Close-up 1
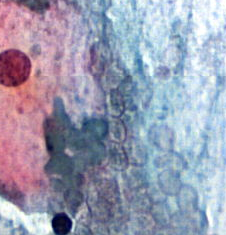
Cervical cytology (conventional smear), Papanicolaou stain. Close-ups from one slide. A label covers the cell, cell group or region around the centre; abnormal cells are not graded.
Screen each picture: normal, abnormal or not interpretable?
Interpretation: not suitable for evaluation.
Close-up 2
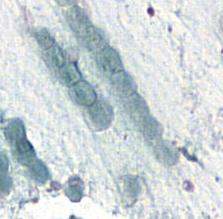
Seen here: not suitable for evaluation.
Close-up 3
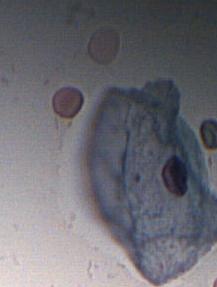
Seen here: not suitable for evaluation.
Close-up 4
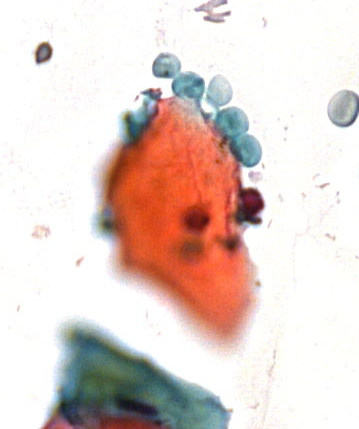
Not suitable for evaluation.
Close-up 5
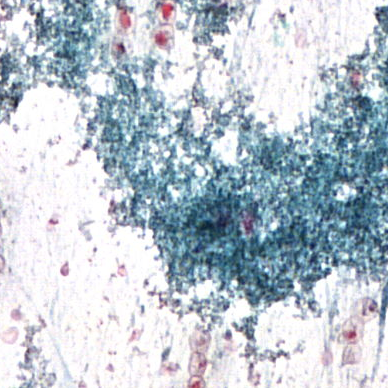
Not suitable for evaluation.